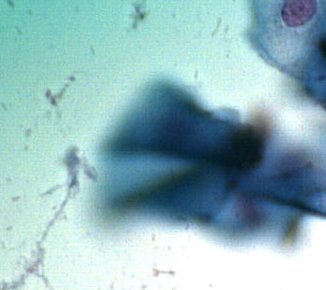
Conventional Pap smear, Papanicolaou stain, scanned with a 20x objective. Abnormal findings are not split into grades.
Screening result: not suitable for evaluation